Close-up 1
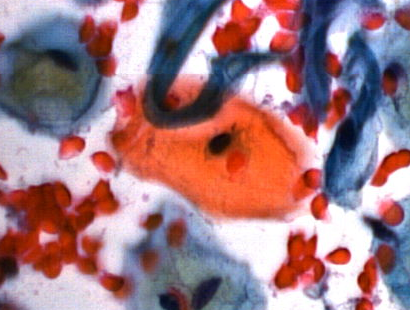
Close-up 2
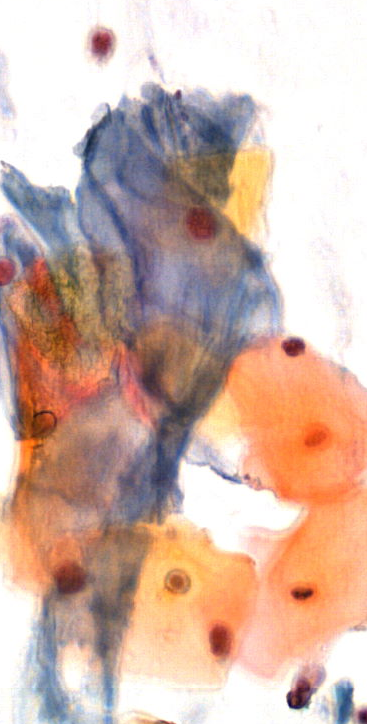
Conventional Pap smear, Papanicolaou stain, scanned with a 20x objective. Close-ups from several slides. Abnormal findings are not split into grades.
Close-up 1: negative for intraepithelial lesion or malignancy (NILM)
Close-up 2: negative for intraepithelial lesion or malignancy (NILM)